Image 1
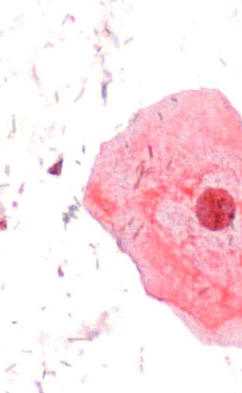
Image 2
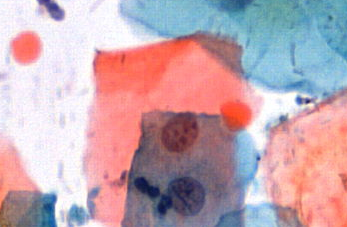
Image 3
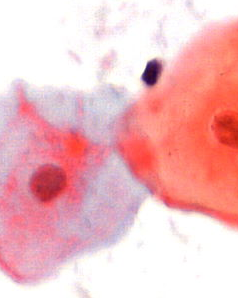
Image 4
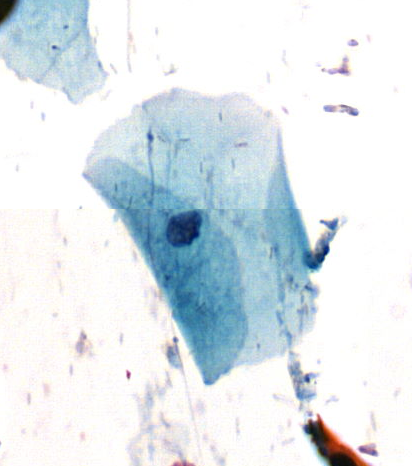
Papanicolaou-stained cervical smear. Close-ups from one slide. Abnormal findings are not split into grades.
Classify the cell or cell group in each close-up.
Image 1: normal cells (NILM)
Image 2: normal cells (NILM)
Image 3: not suitable for evaluation
Image 4: normal cells (NILM)